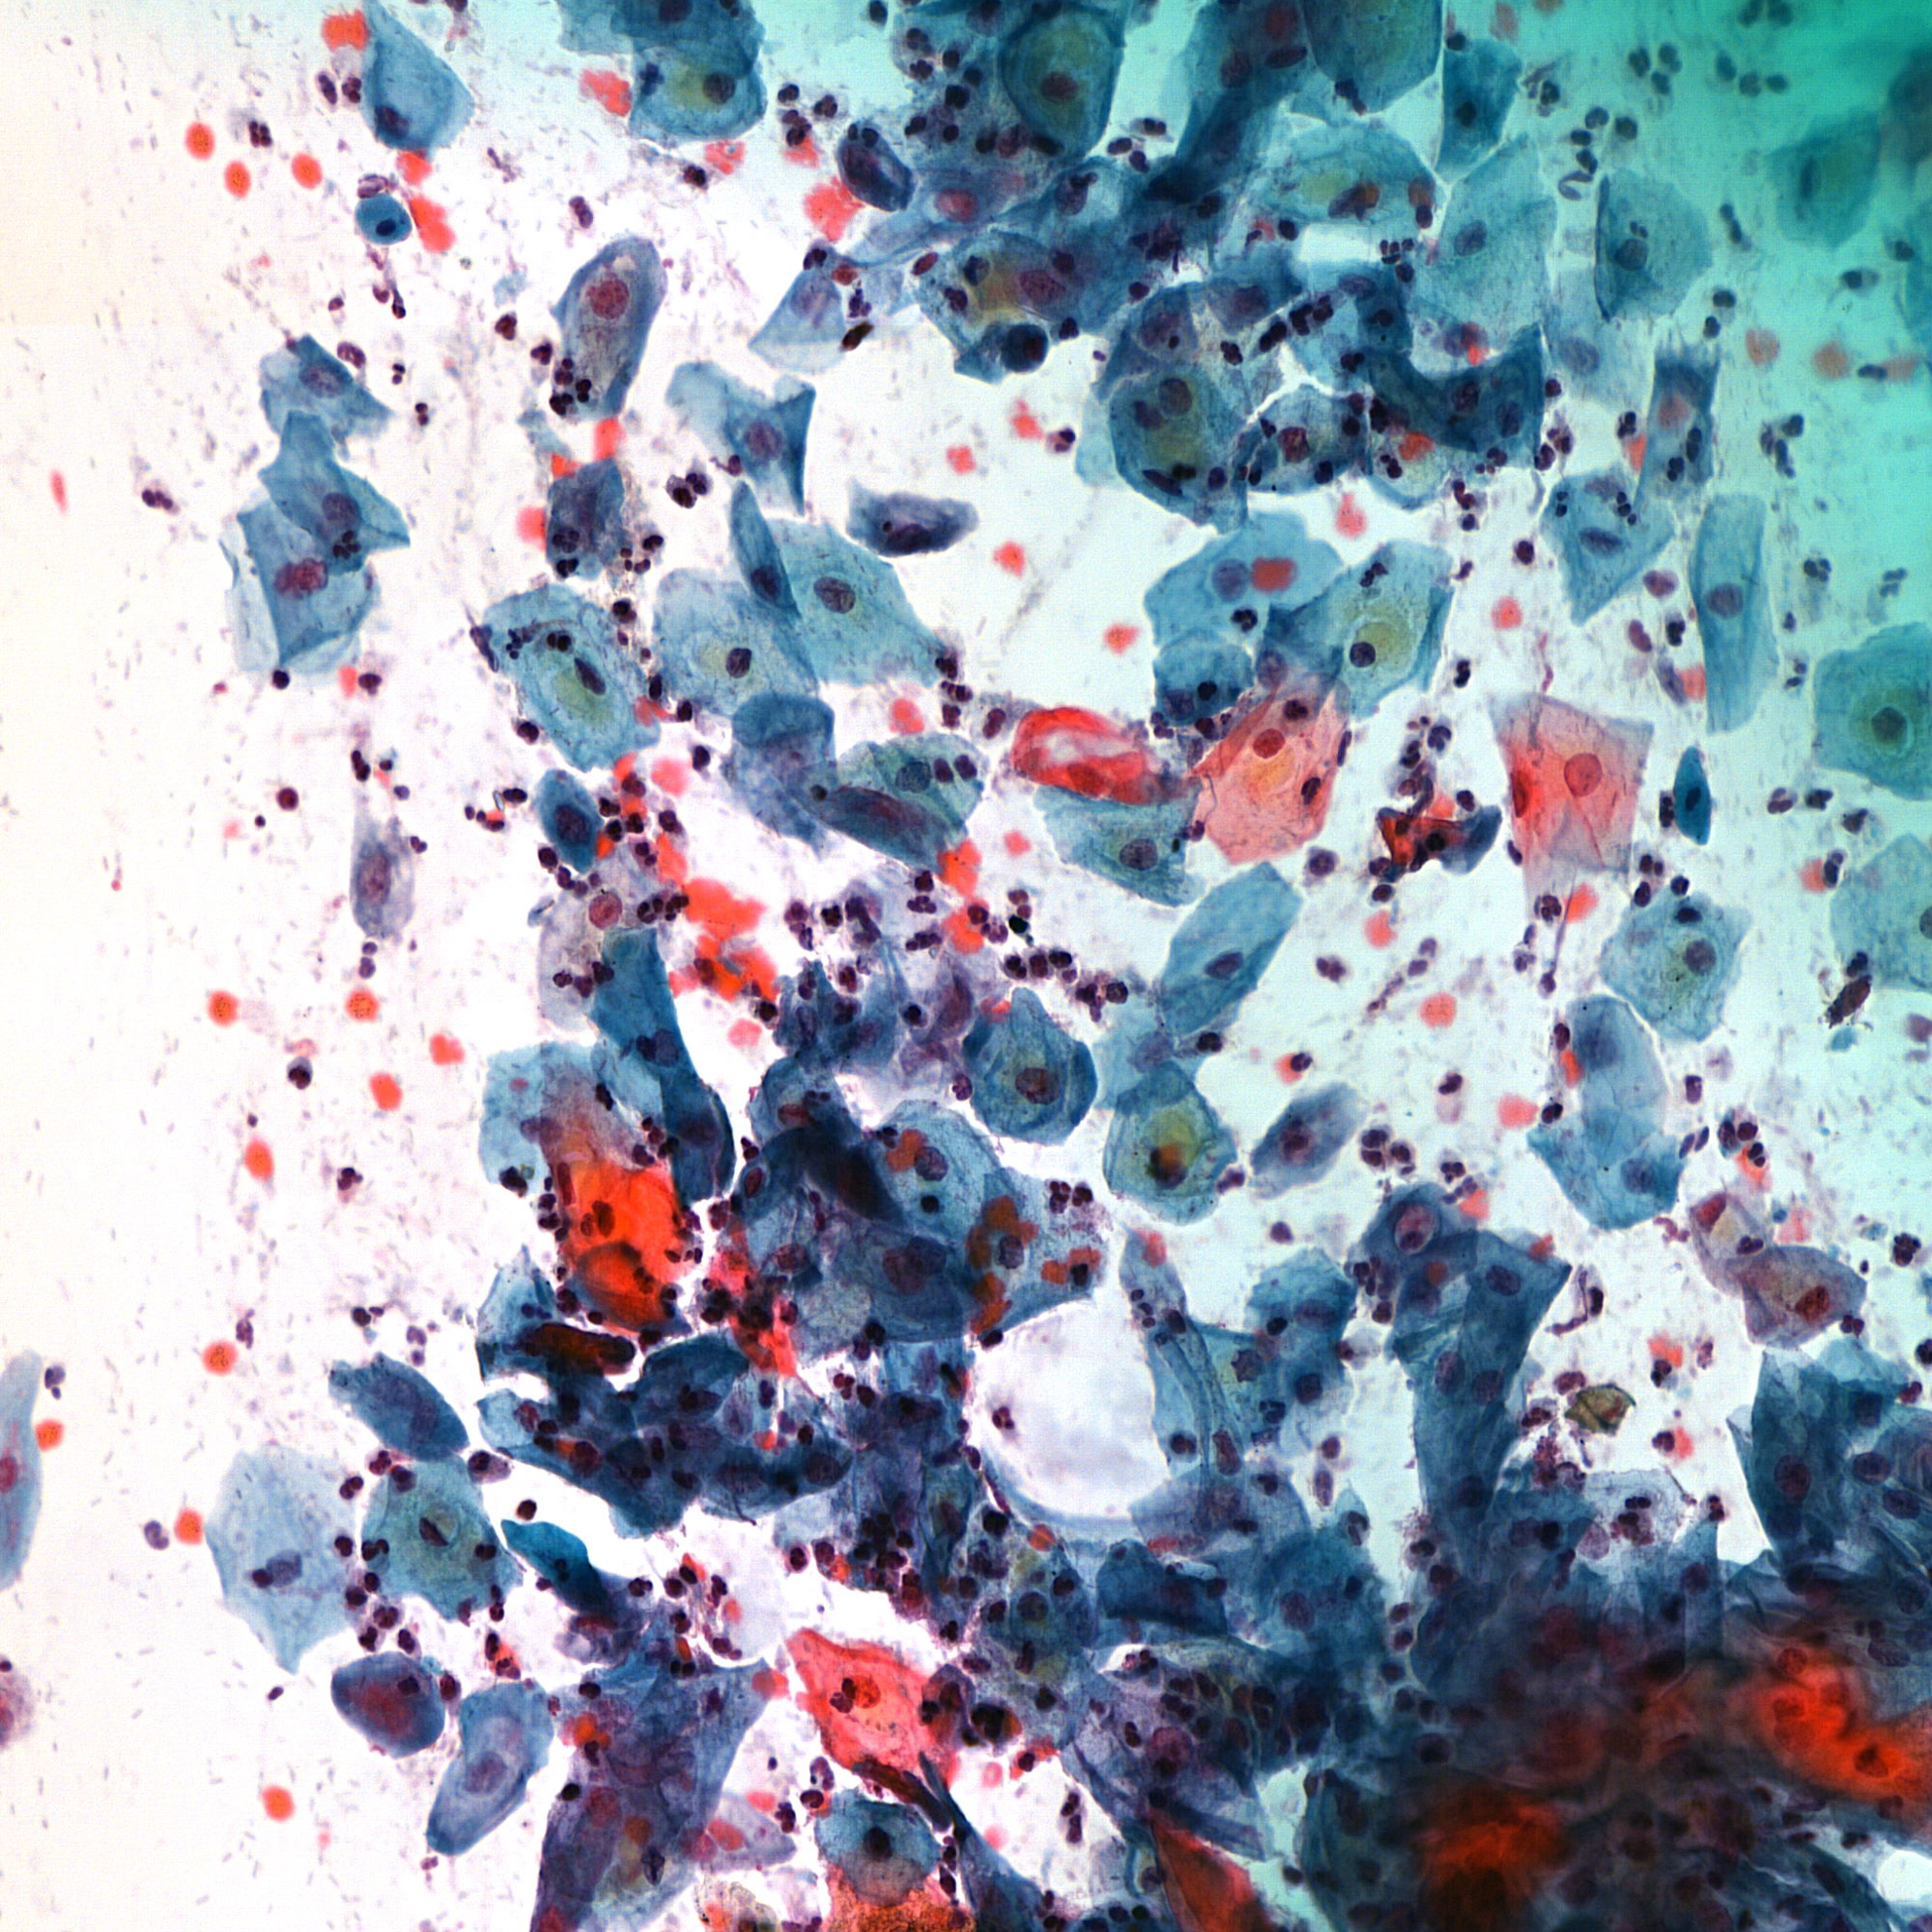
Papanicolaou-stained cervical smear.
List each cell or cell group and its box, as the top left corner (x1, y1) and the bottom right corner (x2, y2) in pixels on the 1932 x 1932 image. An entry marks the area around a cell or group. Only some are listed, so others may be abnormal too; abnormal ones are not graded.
Epithelial cell abnormality: x1=466, y1=148, x2=755, y2=498; x1=152, y1=253, x2=497, y2=763; x1=736, y1=1013, x2=1189, y2=1417; x1=1652, y1=1258, x2=1932, y2=1620
Normal, NILM: x1=1610, y1=1114, x2=1931, y2=1435; x1=1167, y1=1397, x2=1387, y2=1616